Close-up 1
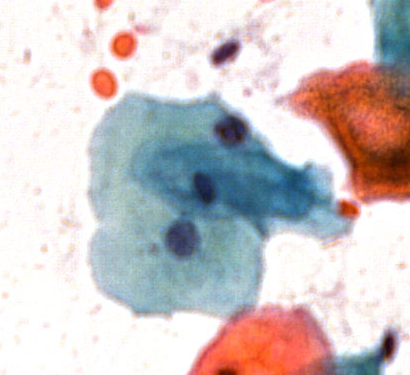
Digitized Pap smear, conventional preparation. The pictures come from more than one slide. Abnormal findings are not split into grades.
Read as negative for intraepithelial lesion or malignancy (NILM).
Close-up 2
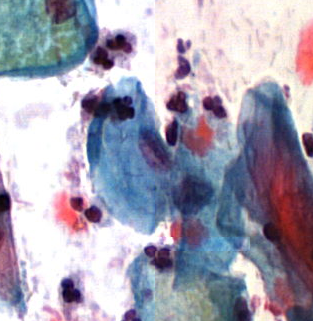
Negative for intraepithelial lesion or malignancy (NILM).
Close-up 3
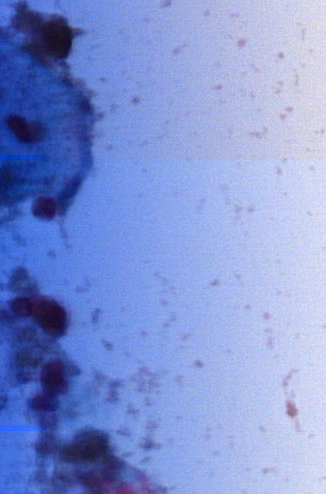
Classified as not interpretable.
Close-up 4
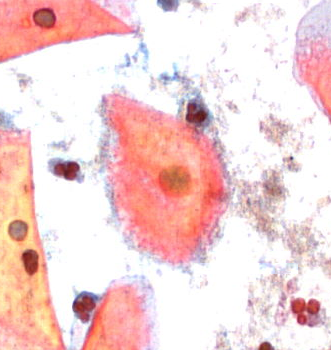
Classified as not interpretable.
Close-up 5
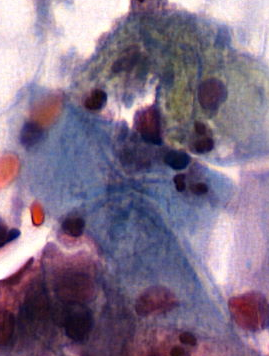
Negative for intraepithelial lesion or malignancy (NILM).
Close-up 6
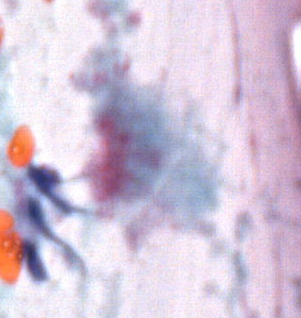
Not interpretable.
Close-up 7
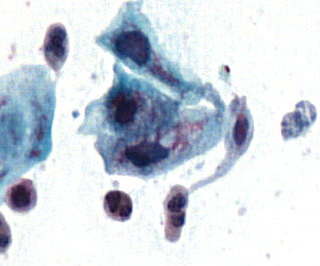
Epithelial cell abnormality.
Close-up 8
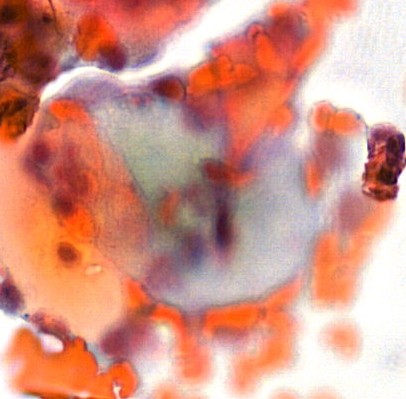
Not interpretable.